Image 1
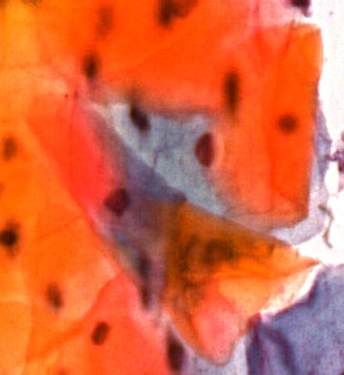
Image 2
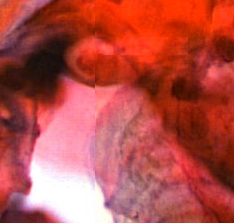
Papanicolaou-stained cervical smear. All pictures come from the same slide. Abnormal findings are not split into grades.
{"image_1": "normal cells (NILM)", "image_2": "not interpretable"}